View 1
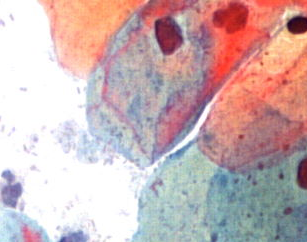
Cervical cytology (conventional smear), Papanicolaou stain.
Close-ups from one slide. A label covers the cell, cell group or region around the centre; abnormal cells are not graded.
Screening result: negative for intraepithelial lesion or malignancy (NILM)
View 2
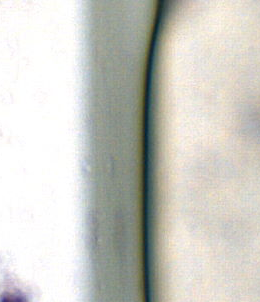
Screening result: unsuitable for assessment
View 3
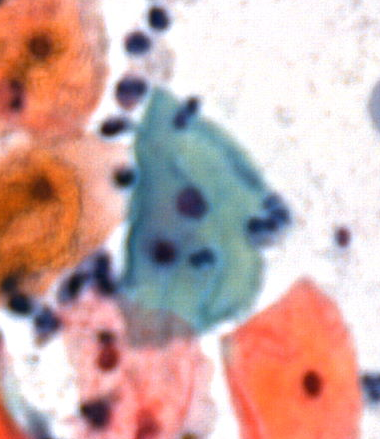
Screening result: unsuitable for assessment